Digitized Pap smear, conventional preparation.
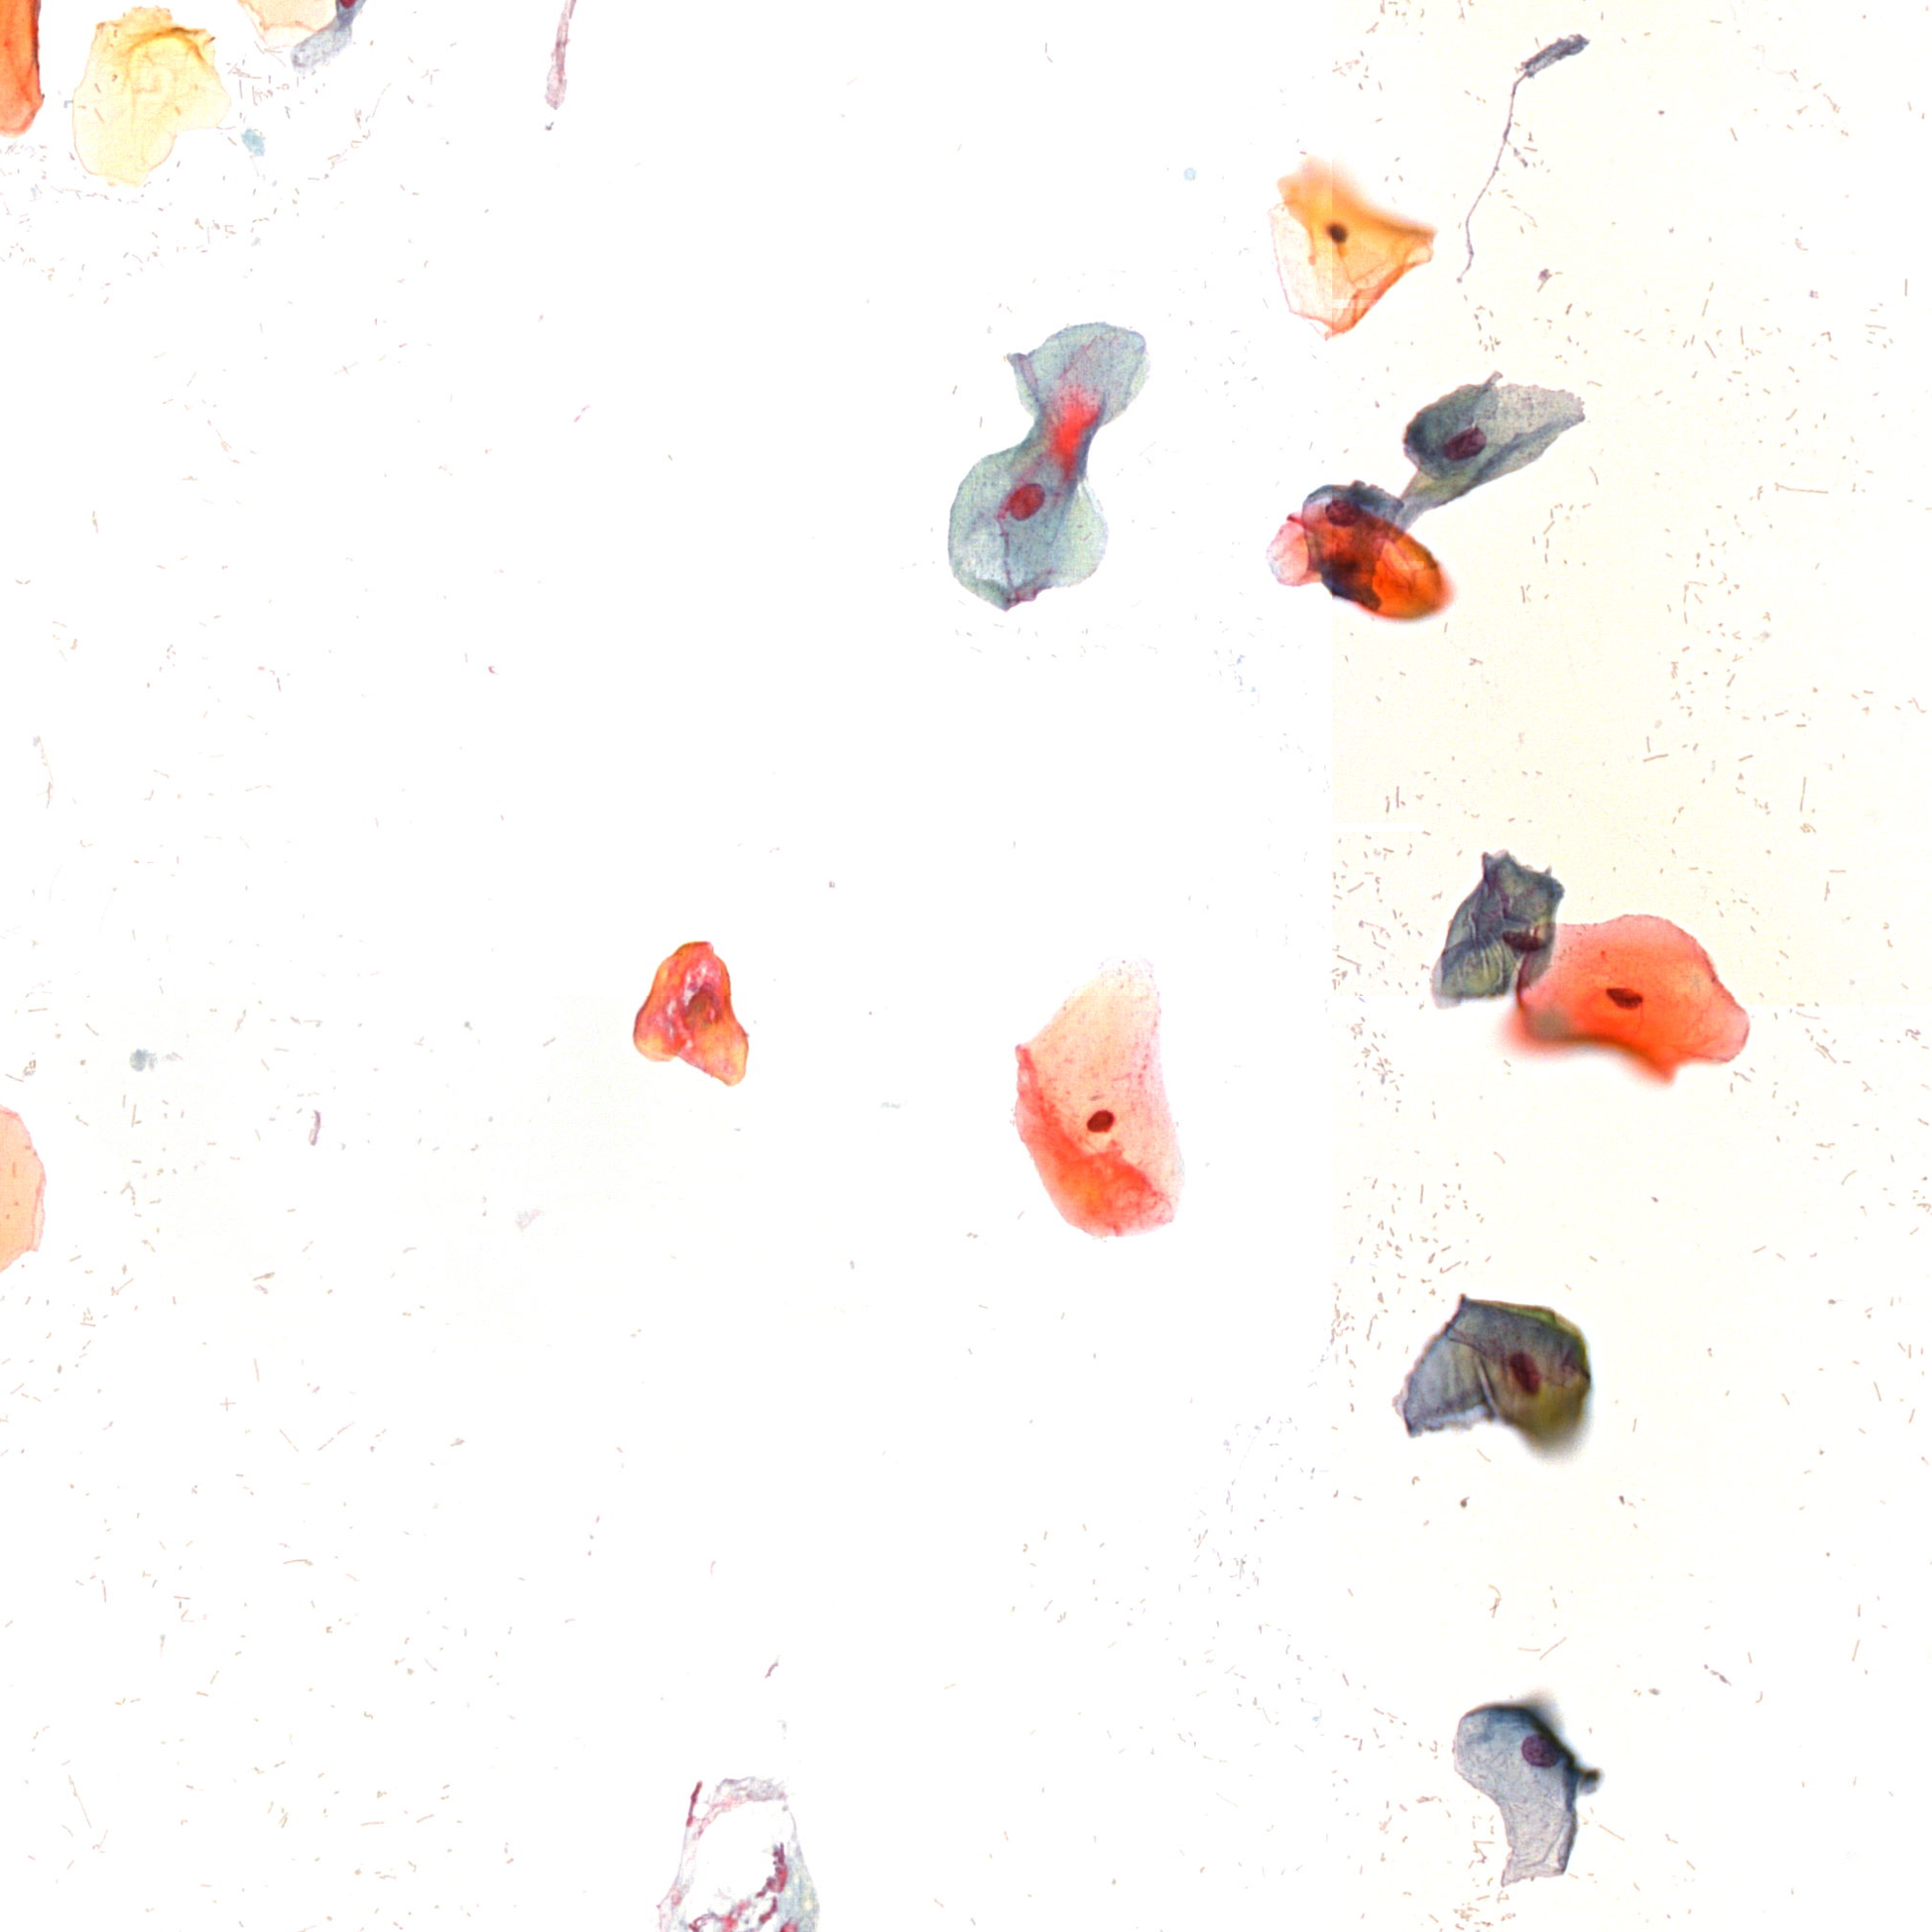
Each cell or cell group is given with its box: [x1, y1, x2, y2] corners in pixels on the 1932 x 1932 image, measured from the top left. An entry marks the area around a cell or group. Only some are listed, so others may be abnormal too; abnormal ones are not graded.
Abnormal epithelial cells at [1323, 301, 1666, 591]
No epithelial abnormality (NILM) at [1311, 1210, 1683, 1544]
No epithelial abnormality (NILM) at [1369, 1609, 1681, 1932]